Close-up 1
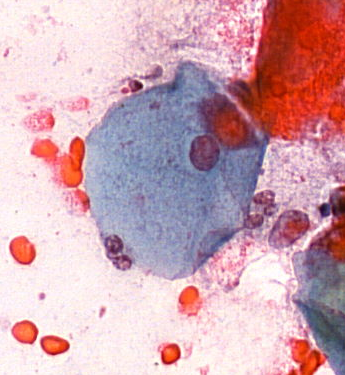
Cervical cytology (conventional smear), Papanicolaou stain.
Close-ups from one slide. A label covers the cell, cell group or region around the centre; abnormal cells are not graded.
{"screening_result": "normal cells (NILM)"}
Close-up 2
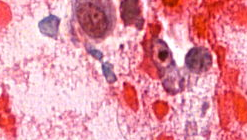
{"screening_result": "not interpretable"}
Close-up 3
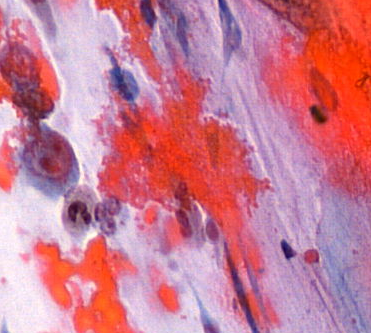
{"screening_result": "not interpretable"}
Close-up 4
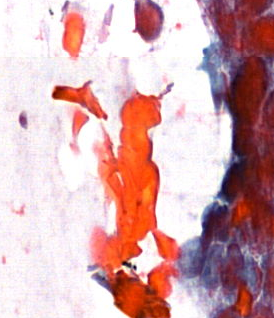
{"screening_result": "not interpretable"}
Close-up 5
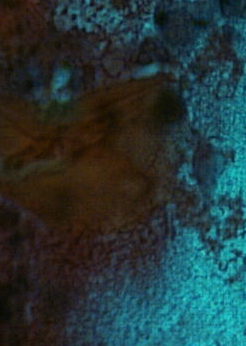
{"screening_result": "not interpretable"}
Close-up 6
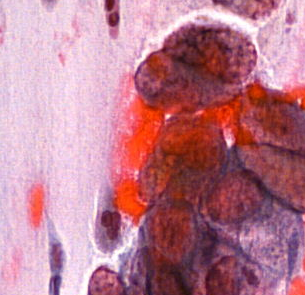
{"screening_result": "normal cells (NILM)"}